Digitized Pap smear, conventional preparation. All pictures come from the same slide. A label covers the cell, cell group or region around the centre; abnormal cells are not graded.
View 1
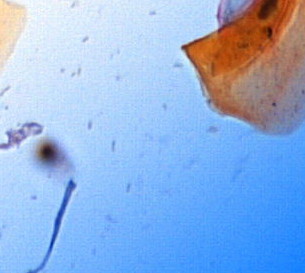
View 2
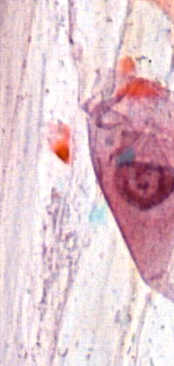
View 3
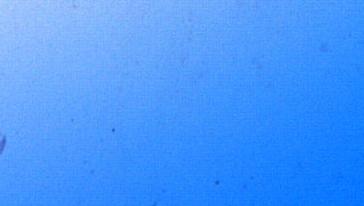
View 1: not suitable for evaluation
View 2: abnormal cells (epithelial cell abnormality)
View 3: not suitable for evaluation